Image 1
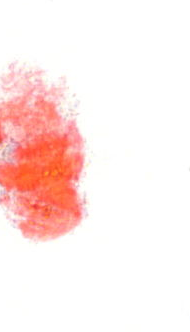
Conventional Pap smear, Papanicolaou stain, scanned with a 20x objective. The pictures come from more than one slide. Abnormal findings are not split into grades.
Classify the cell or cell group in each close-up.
Not suitable for evaluation.
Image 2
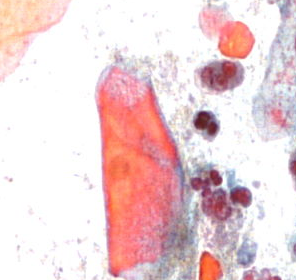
Interpretation: not suitable for evaluation.
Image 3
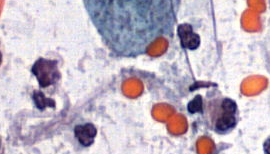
Classified as not suitable for evaluation.
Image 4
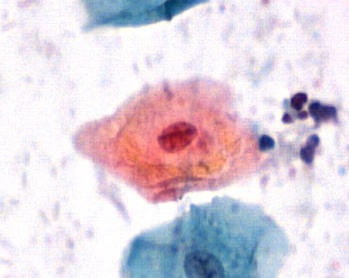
Normal, NILM.